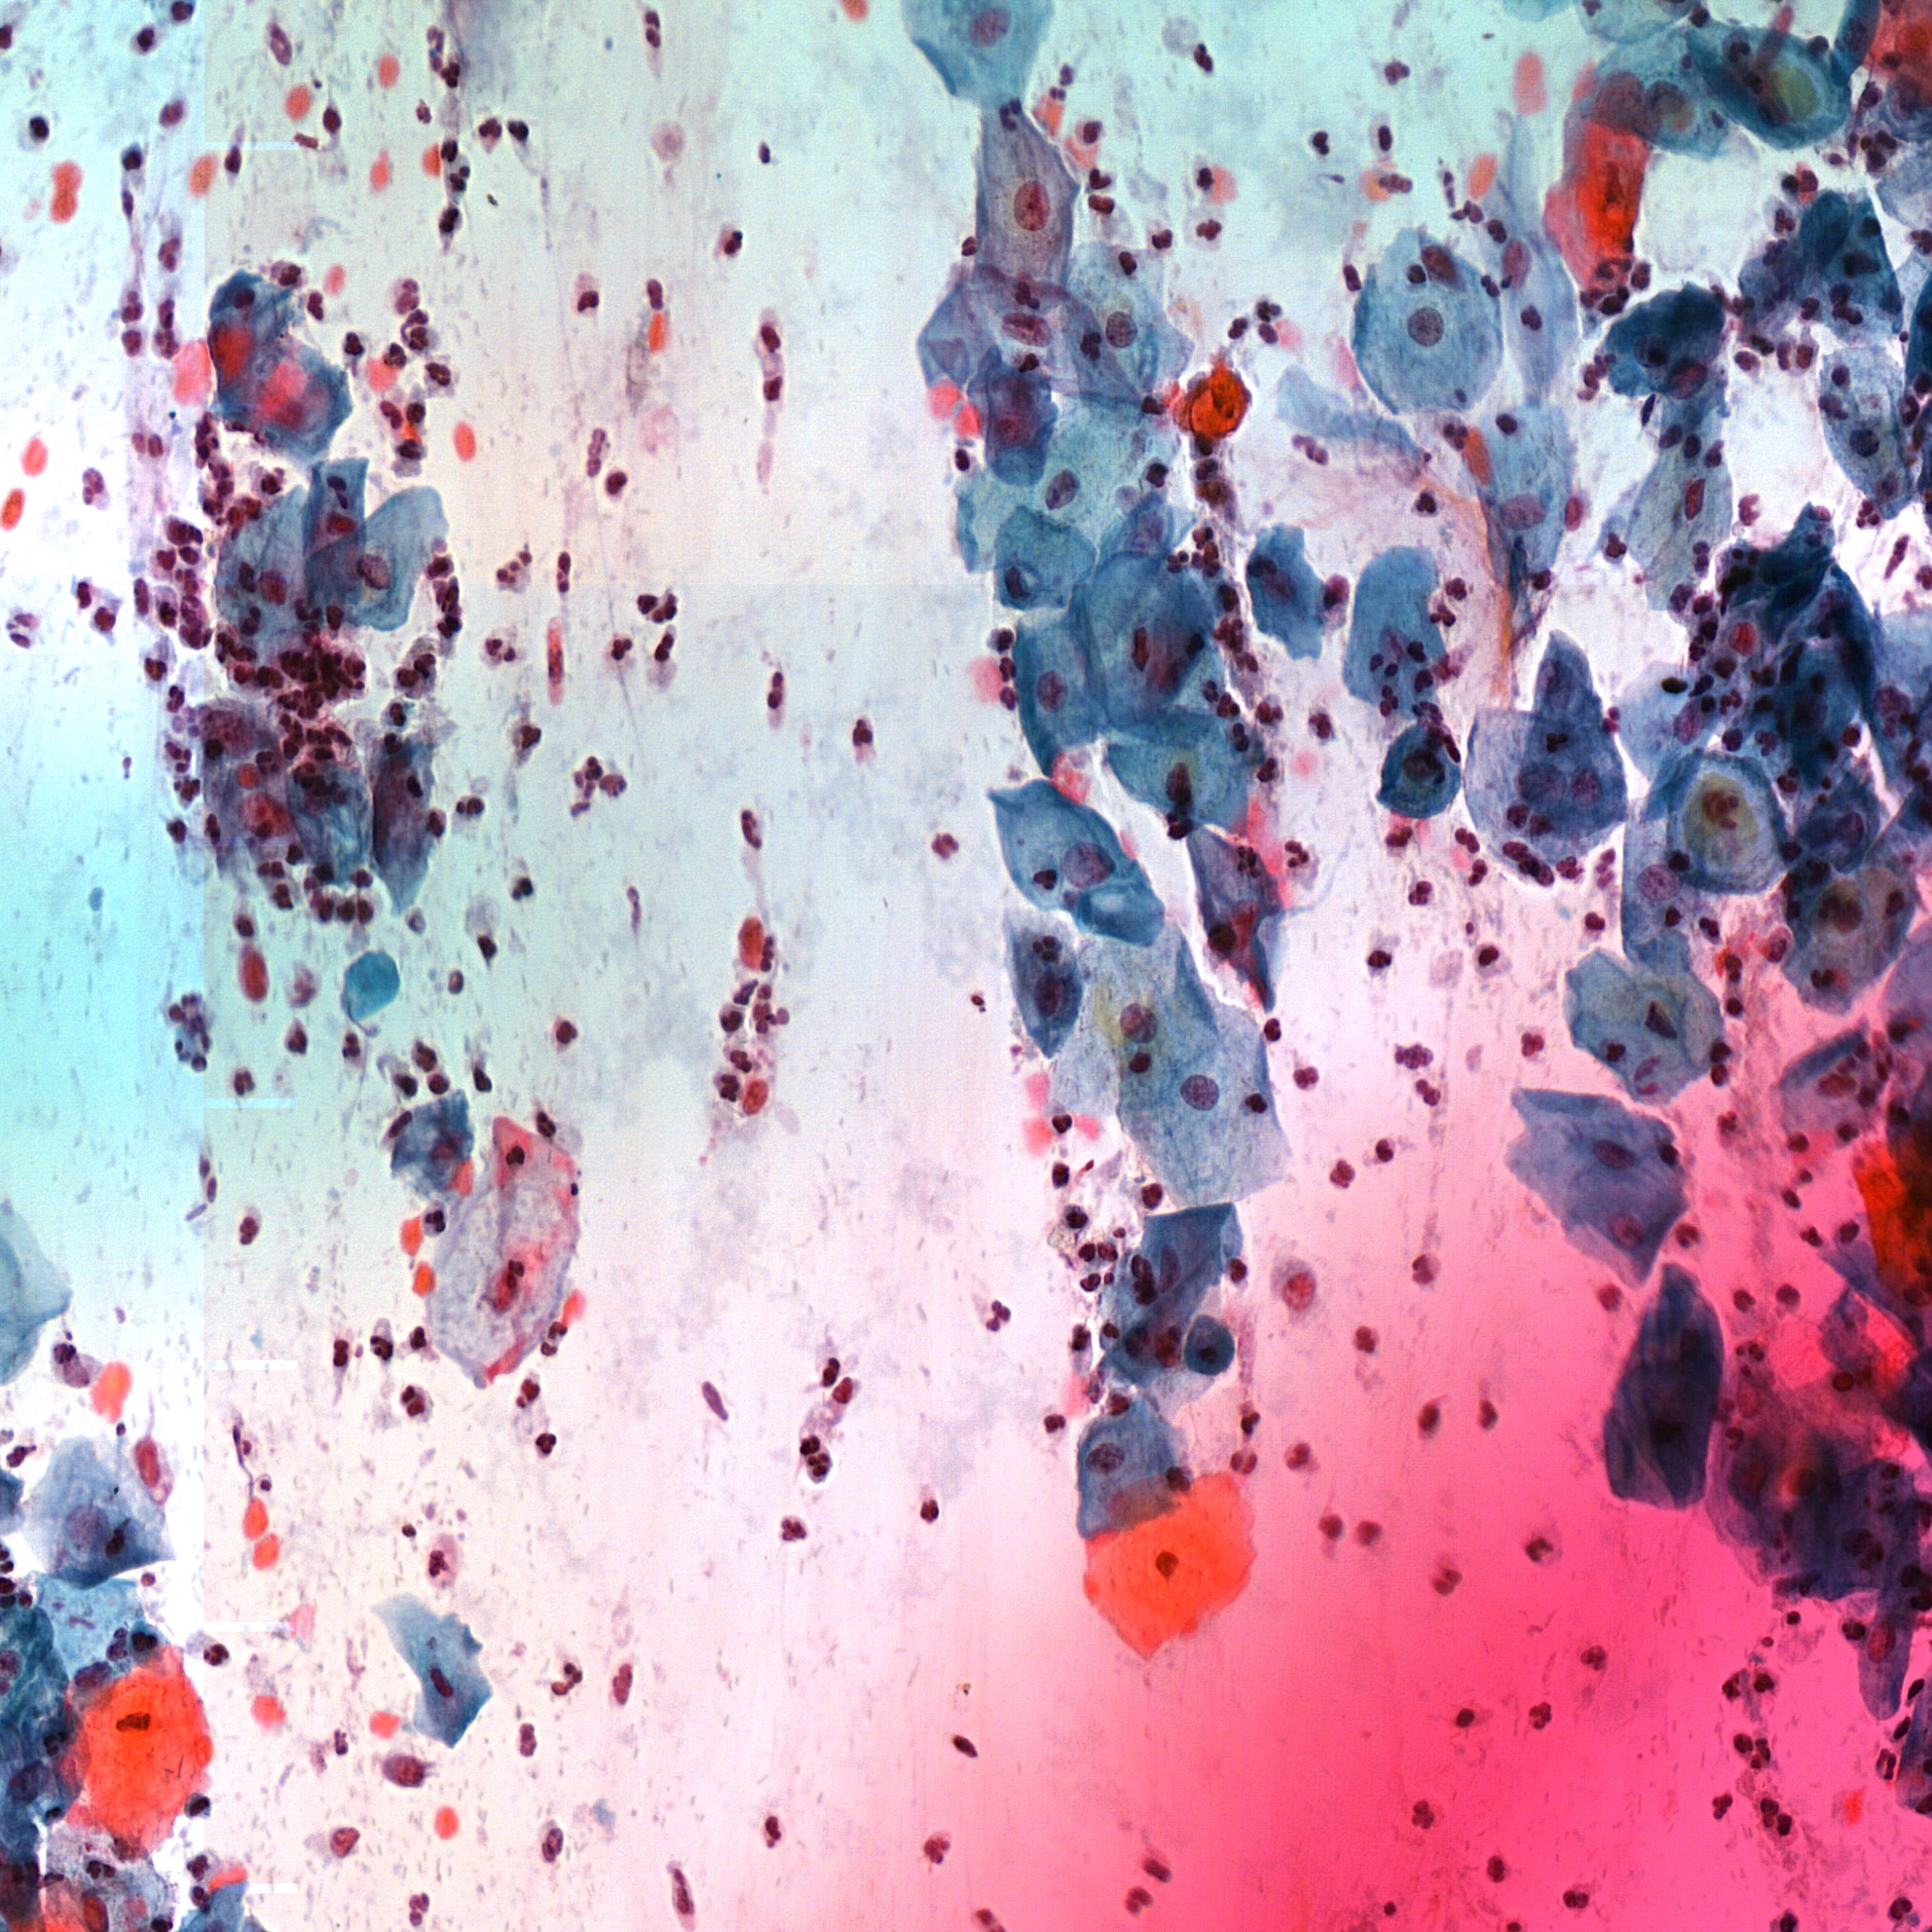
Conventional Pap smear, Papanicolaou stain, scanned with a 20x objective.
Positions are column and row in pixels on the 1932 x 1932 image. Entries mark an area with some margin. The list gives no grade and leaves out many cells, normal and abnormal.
No epithelial abnormality (NILM): column 1430, row 329; column 338, row 571; column 1406, row 624; column 1264, row 1619